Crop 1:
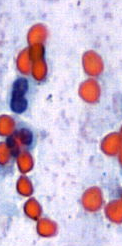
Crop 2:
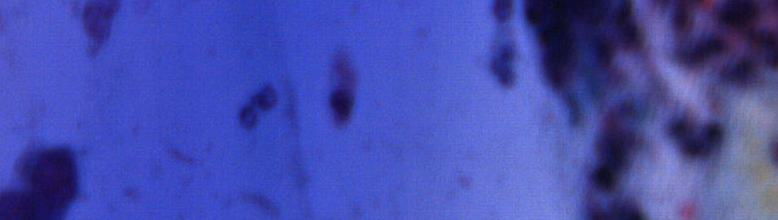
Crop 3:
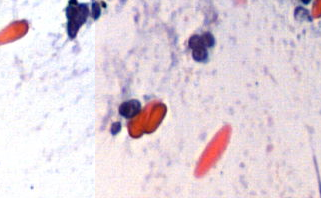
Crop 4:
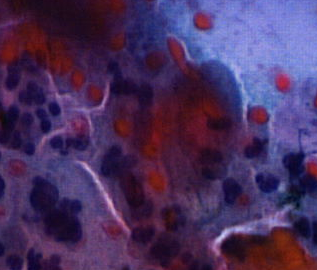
Digitized Pap smear, conventional preparation.
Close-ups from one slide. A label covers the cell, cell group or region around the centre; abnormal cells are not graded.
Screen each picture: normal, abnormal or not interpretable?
Crop 1: not suitable for evaluation
Crop 2: not suitable for evaluation
Crop 3: not suitable for evaluation
Crop 4: not suitable for evaluation